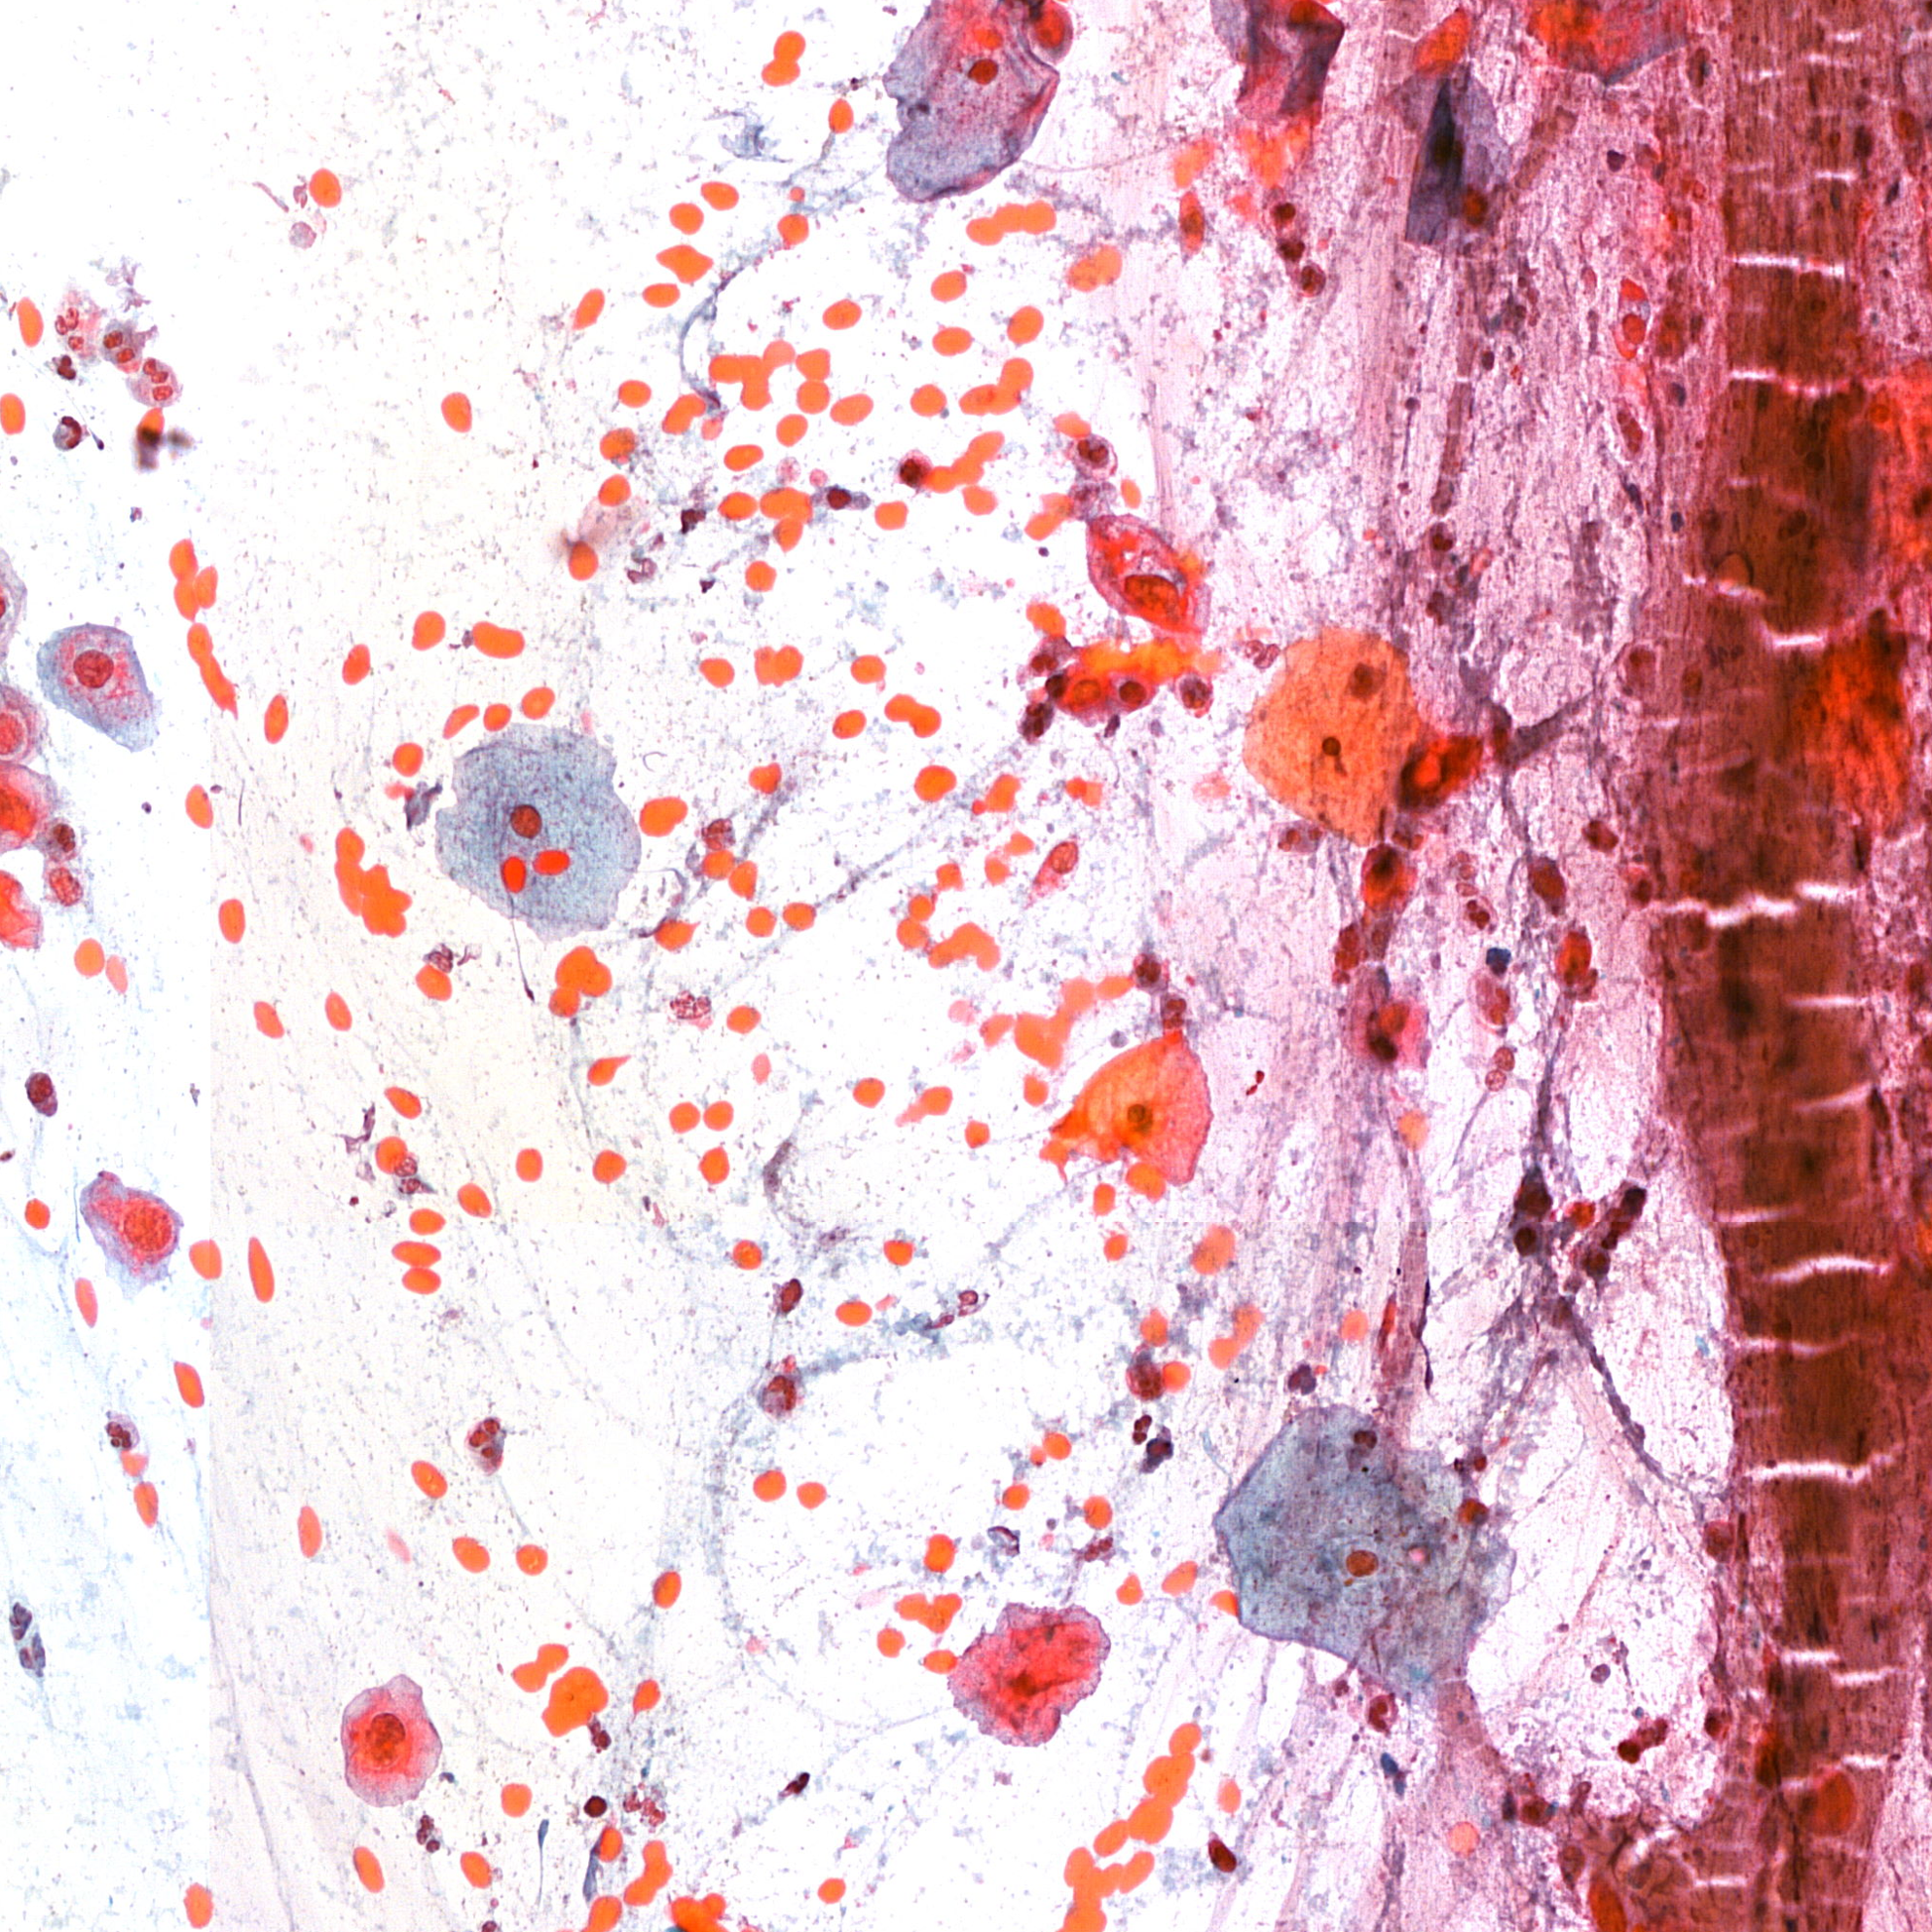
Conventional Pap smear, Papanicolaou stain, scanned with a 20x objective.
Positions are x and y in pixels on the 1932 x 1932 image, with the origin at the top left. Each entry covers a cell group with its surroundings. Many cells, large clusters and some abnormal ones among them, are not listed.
- x=972, y=128: no epithelial abnormality (NILM)
- x=541, y=832: no epithelial abnormality (NILM)
- x=1356, y=1548: no epithelial abnormality (NILM)